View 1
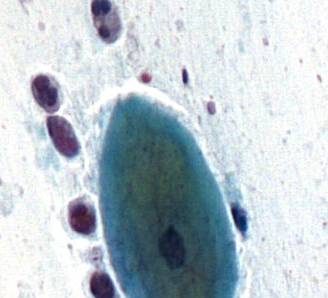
Digitized Pap smear, conventional preparation.
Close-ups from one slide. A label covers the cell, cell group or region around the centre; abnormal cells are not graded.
Read as unsuitable for assessment.
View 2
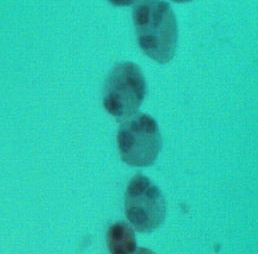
Seen here: unsuitable for assessment.
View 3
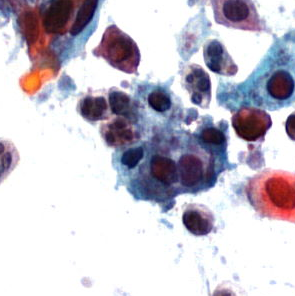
Interpretation: abnormal epithelial cells.
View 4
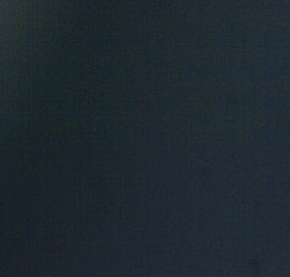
Seen here: unsuitable for assessment.
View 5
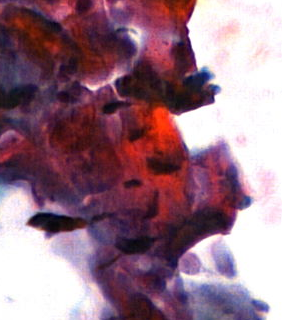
Read as abnormal epithelial cells.